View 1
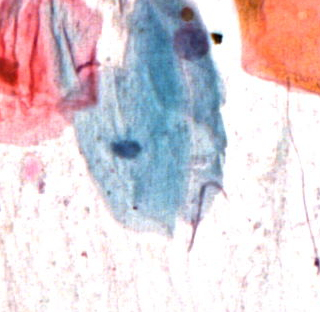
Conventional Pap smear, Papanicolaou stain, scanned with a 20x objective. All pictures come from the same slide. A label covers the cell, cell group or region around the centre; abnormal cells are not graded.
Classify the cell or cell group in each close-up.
Seen here: not interpretable.
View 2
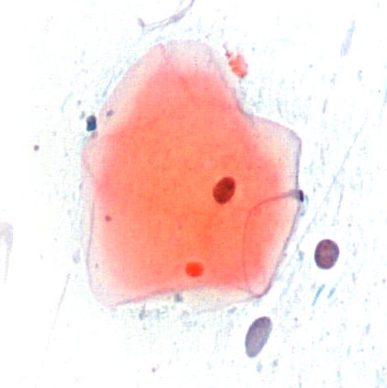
Seen here: normal, NILM.
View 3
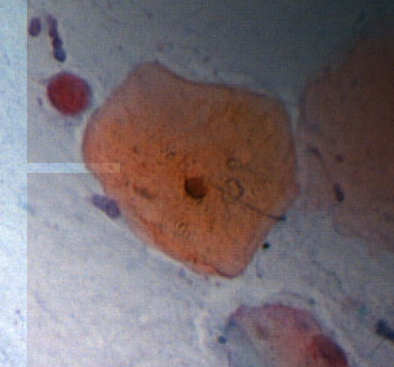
Normal, NILM.
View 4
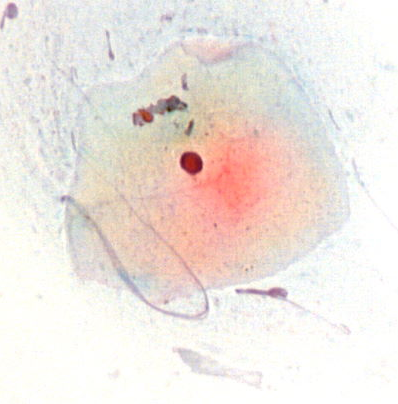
Interpretation: normal, NILM.
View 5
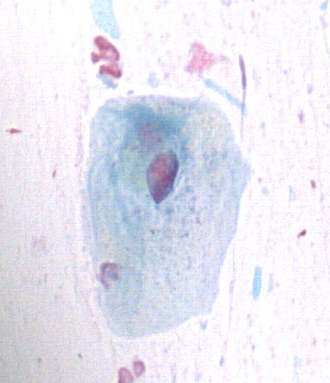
Normal, NILM.
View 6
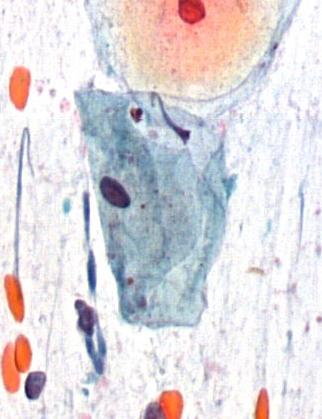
Seen here: normal, NILM.